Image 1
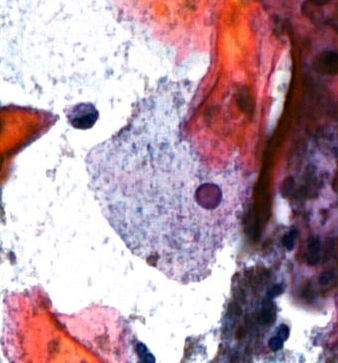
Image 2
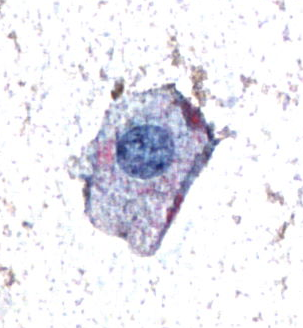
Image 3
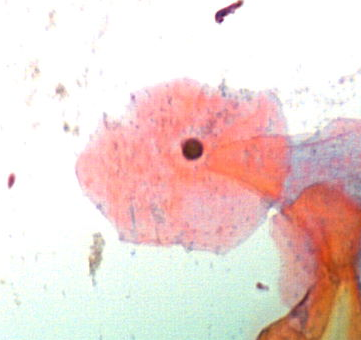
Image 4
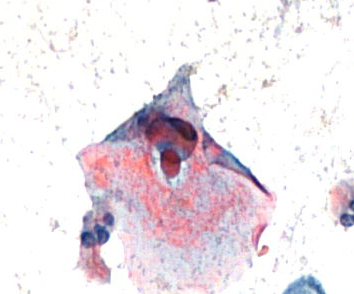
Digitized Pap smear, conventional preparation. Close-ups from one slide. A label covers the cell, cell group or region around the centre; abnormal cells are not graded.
Image 1: no epithelial abnormality (NILM)
Image 2: abnormal cells (epithelial cell abnormality)
Image 3: no epithelial abnormality (NILM)
Image 4: no epithelial abnormality (NILM)